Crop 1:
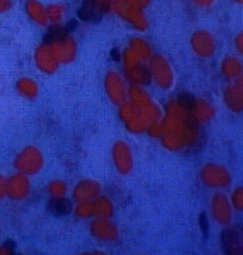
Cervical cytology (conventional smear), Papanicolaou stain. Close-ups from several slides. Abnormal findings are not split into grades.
Classified as unsuitable for assessment.
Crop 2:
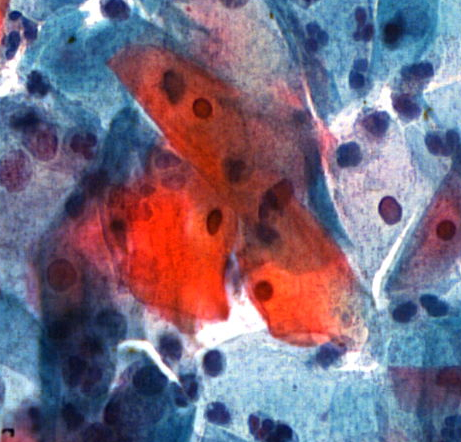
Read as negative for intraepithelial lesion or malignancy (NILM).
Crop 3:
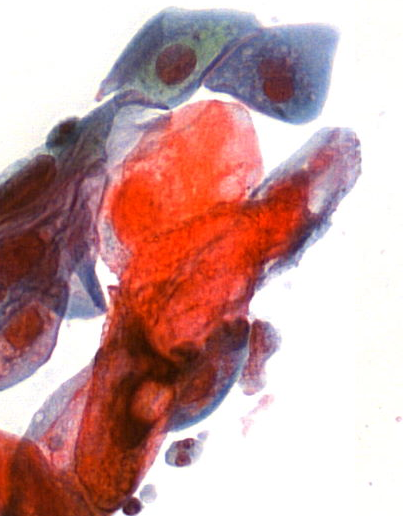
Epithelial cell abnormality.
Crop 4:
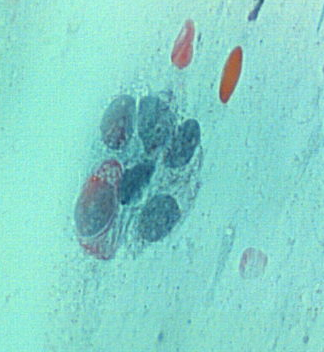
Seen here: negative for intraepithelial lesion or malignancy (NILM).
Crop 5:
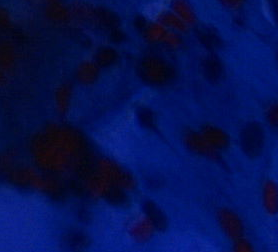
Seen here: unsuitable for assessment.
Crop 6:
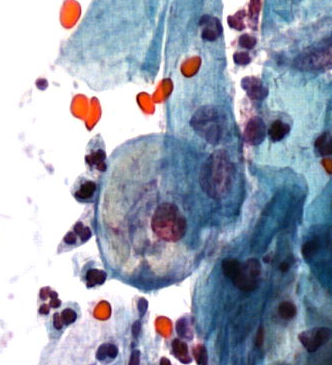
Epithelial cell abnormality.